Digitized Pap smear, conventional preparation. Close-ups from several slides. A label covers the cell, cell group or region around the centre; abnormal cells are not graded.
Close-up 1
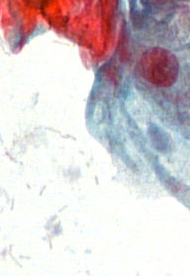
Interpretation: not interpretable.
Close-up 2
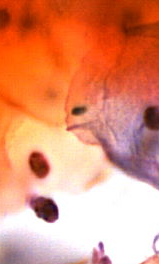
Interpretation: normal, NILM.
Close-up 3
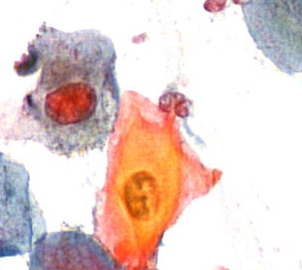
Read as abnormal epithelial cells.
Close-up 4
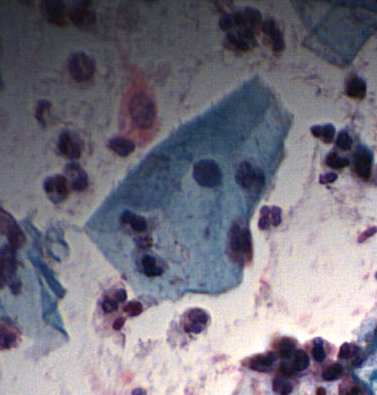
Normal, NILM.
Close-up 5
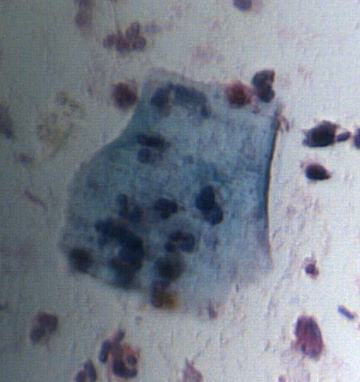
Normal, NILM.
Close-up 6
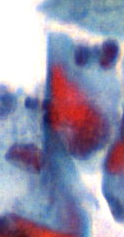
Normal, NILM.
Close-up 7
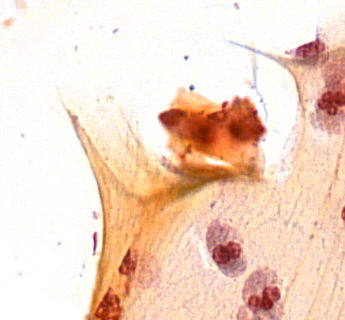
Seen here: abnormal epithelial cells.
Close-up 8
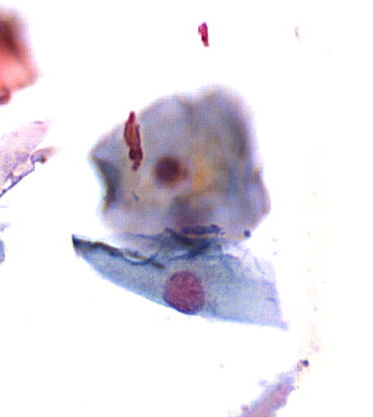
Seen here: normal, NILM.